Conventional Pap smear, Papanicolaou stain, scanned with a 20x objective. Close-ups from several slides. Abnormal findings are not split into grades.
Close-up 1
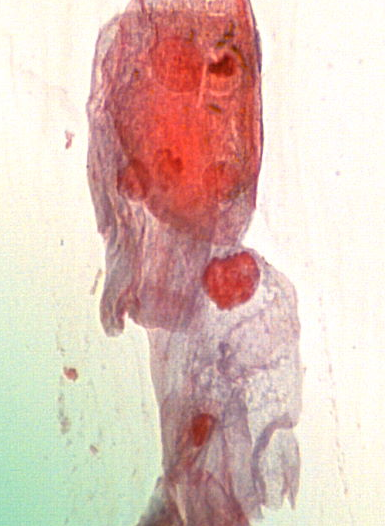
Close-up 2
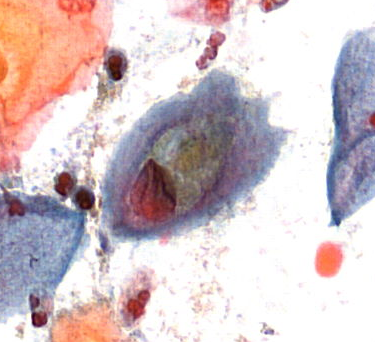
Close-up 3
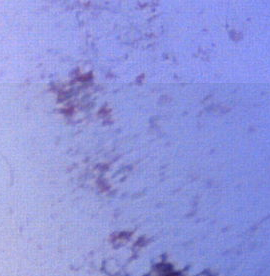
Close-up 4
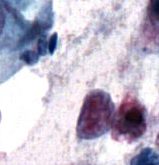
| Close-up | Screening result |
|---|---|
| 1 | epithelial cell abnormality |
| 2 | epithelial cell abnormality |
| 3 | not interpretable |
| 4 | not interpretable |